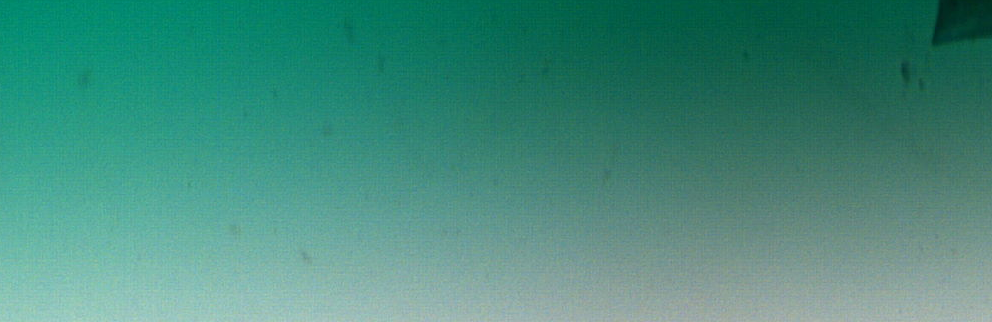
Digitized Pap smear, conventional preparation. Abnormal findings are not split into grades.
Seen here: unsuitable for assessment.